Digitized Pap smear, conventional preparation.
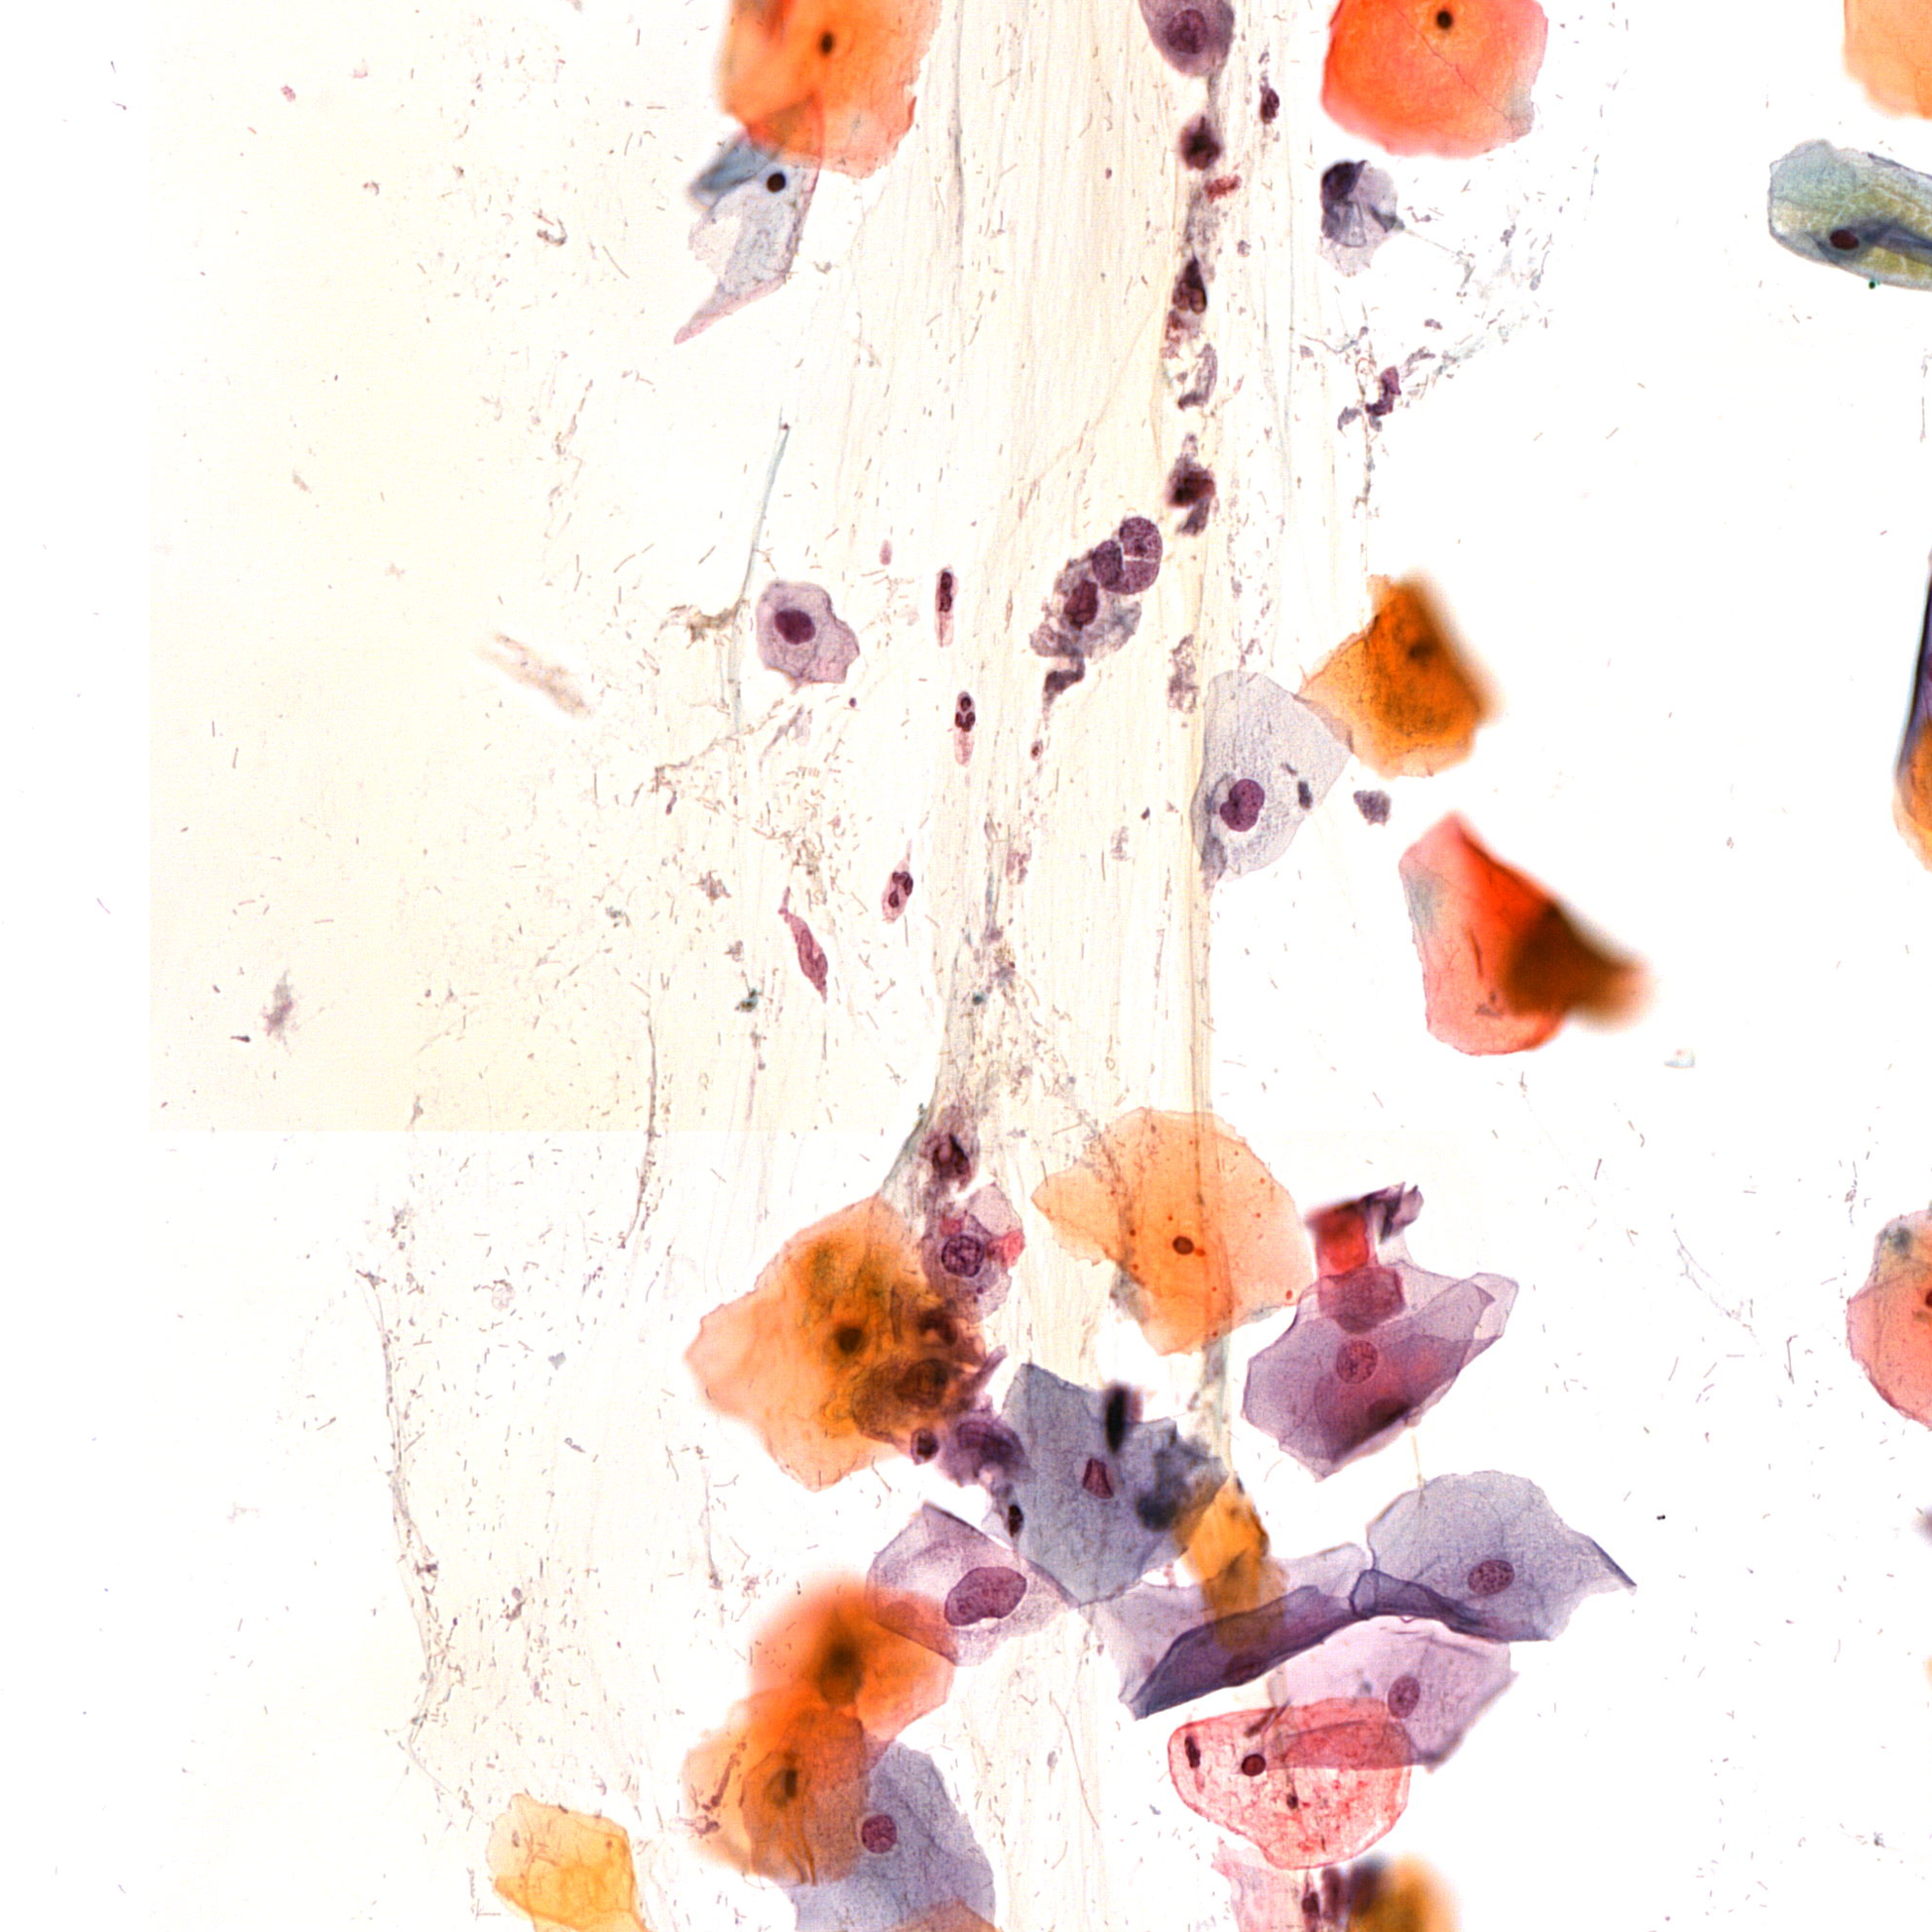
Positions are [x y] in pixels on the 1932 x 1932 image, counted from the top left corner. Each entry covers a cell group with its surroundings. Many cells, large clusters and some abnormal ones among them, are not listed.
Normal, NILM: [1845 216]; [1206 1639]; [892 1810]